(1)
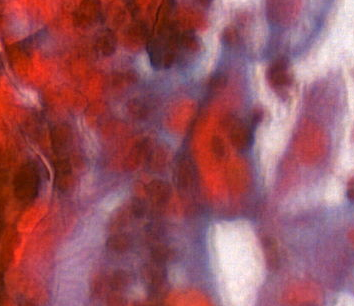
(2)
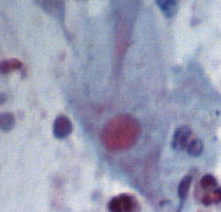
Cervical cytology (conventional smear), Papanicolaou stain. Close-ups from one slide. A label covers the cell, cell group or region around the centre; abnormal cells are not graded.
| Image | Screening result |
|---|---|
| 1 | unsuitable for assessment |
| 2 | unsuitable for assessment |